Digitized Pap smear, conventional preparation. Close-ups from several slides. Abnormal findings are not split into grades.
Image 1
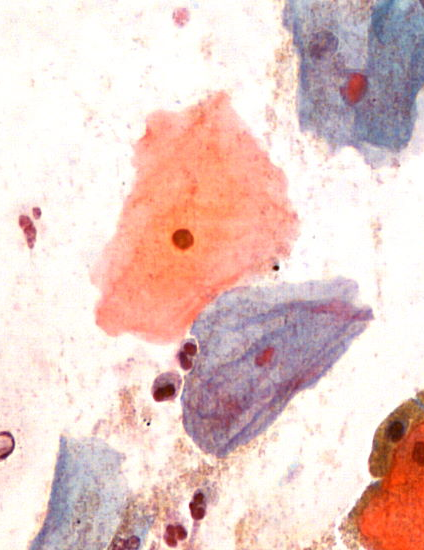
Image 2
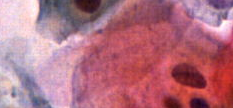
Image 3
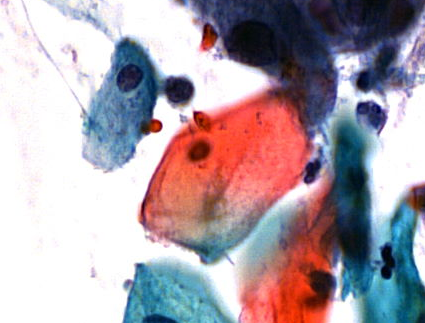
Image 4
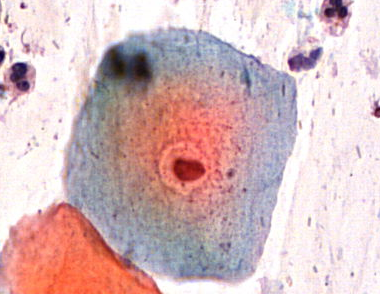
{"image_1": "normal cells (NILM)", "image_2": "normal cells (NILM)", "image_3": "not interpretable", "image_4": "normal cells (NILM)"}